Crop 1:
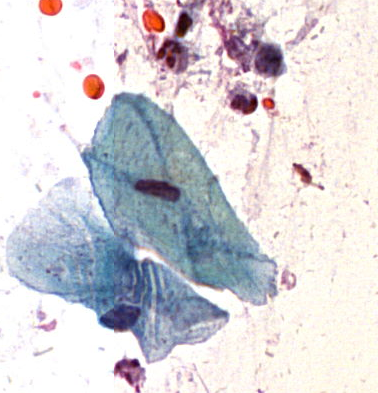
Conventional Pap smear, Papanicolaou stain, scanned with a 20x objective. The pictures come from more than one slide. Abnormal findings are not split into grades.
Classified as no epithelial abnormality (NILM).
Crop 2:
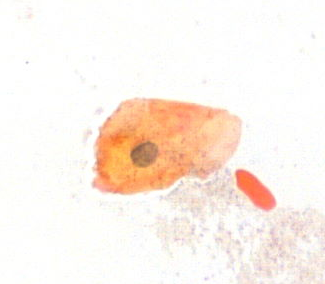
Seen here: no epithelial abnormality (NILM).